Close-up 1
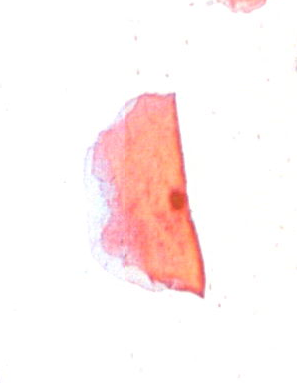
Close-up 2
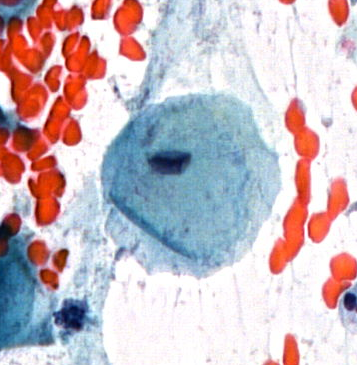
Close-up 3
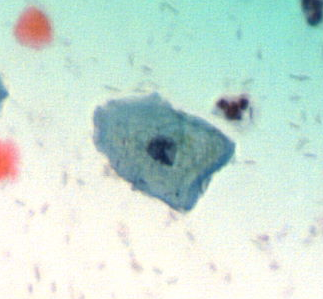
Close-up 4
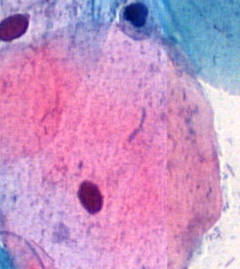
Papanicolaou-stained cervical smear.
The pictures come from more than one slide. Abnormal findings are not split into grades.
Close-up 1: normal cells (NILM)
Close-up 2: normal cells (NILM)
Close-up 3: normal cells (NILM)
Close-up 4: normal cells (NILM)